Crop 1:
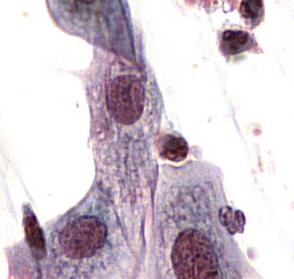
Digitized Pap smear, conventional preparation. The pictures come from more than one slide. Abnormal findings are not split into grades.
Read as abnormal epithelial cells.
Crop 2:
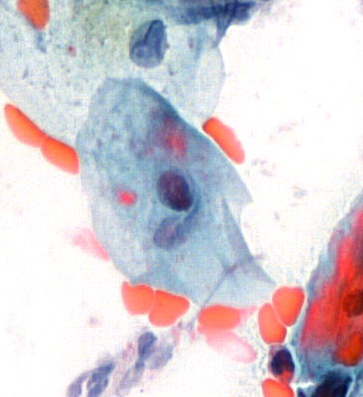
Read as negative for intraepithelial lesion or malignancy (NILM).
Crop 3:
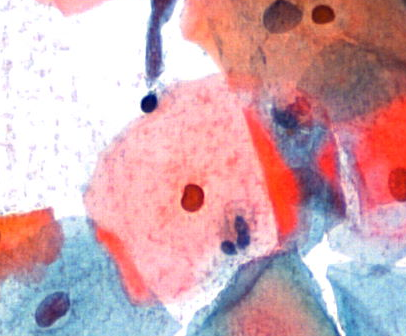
Classified as negative for intraepithelial lesion or malignancy (NILM).
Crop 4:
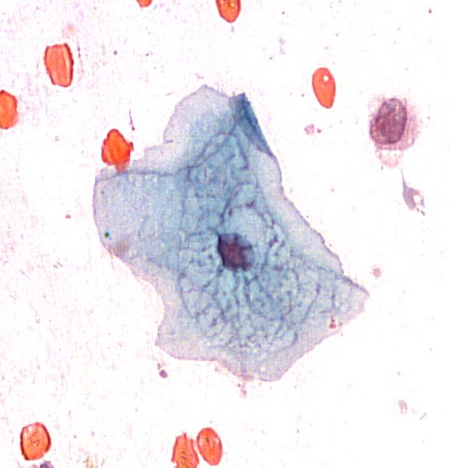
Interpretation: negative for intraepithelial lesion or malignancy (NILM).